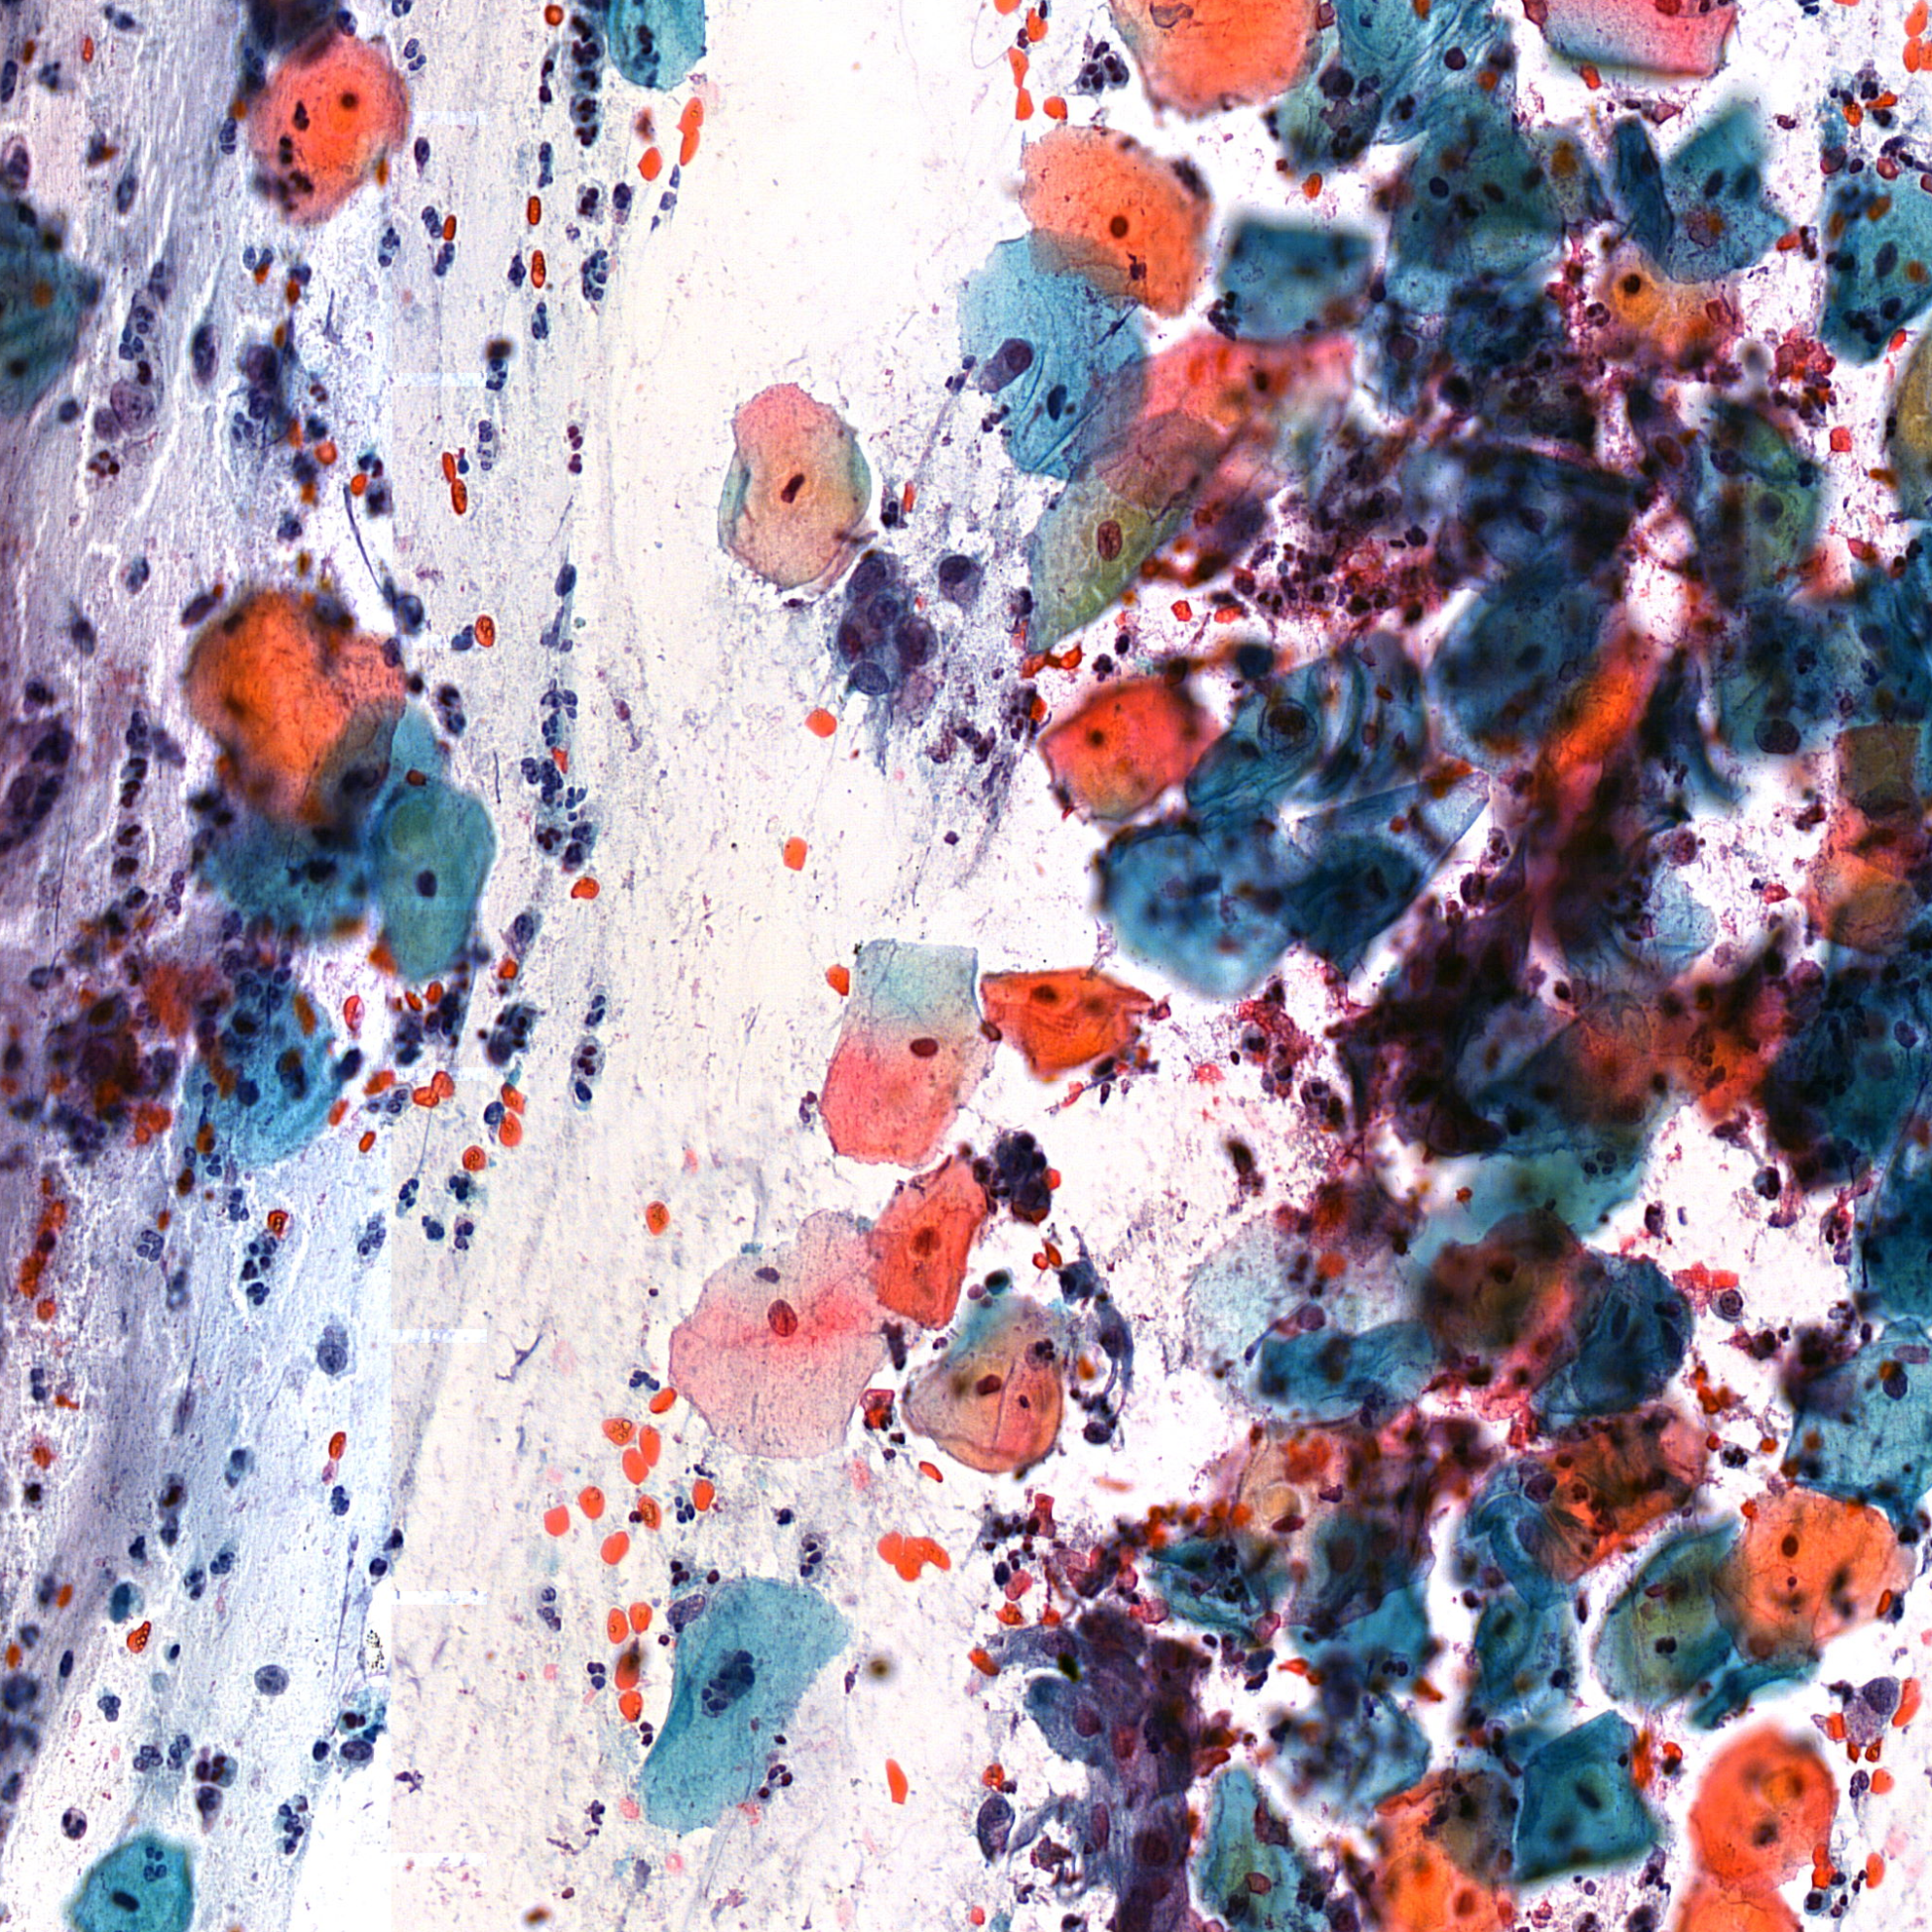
Digitized Pap smear, conventional preparation.
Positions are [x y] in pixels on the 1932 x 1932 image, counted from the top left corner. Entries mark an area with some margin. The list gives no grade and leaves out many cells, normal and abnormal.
Normal, NILM: [331 141]; [1697 175]; [1658 314]; [896 656]; [1126 751]; [994 1385]; [1832 1557]; [744 1700]; [1079 1711]; [1758 1799]
Not suitable for evaluation: [642 38]; [1637 39]; [1876 262]; [44 295]; [1273 425]; [1909 434]; [1503 631]; [1258 1866]